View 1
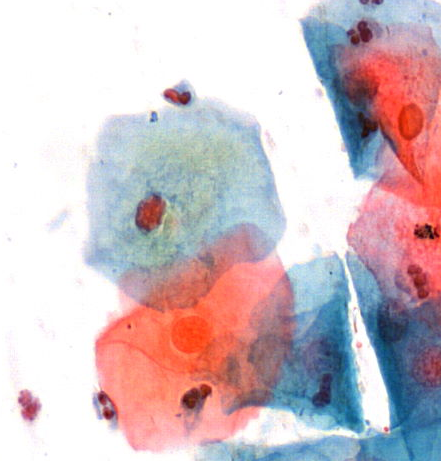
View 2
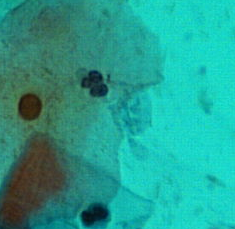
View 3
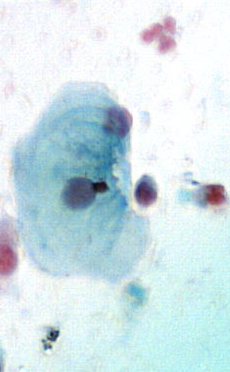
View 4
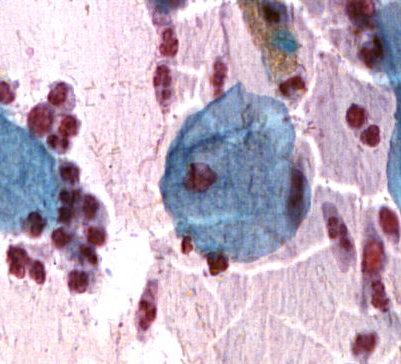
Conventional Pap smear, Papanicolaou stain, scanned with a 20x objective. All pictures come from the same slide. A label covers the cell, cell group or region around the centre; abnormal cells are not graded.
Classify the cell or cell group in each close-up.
View 1: no epithelial abnormality (NILM)
View 2: no epithelial abnormality (NILM)
View 3: no epithelial abnormality (NILM)
View 4: no epithelial abnormality (NILM)